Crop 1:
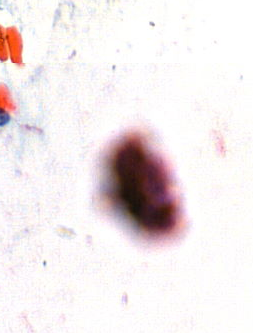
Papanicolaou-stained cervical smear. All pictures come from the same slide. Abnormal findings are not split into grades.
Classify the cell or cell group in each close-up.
Not interpretable.
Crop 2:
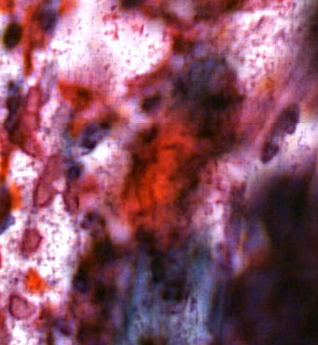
Seen here: not interpretable.
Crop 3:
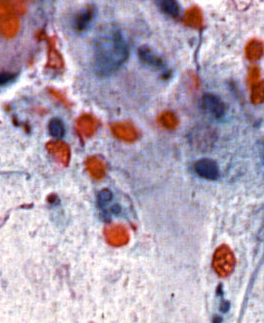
Classified as not interpretable.
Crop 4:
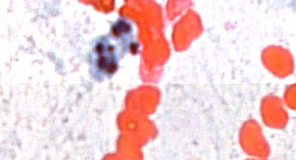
Not interpretable.
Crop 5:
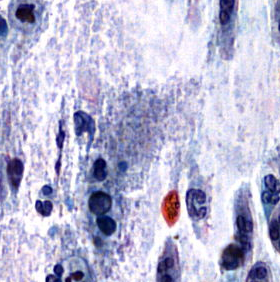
Classified as not interpretable.
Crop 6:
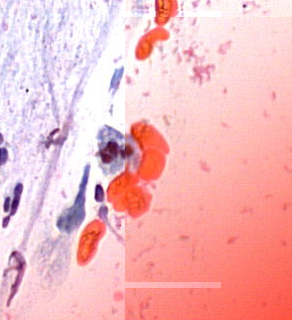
Read as not interpretable.